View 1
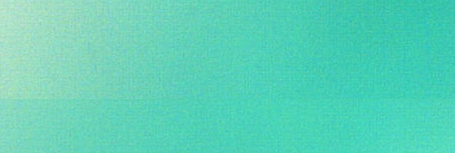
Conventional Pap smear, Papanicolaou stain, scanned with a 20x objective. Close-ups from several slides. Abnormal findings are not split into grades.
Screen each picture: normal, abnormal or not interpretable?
Interpretation: unsuitable for assessment.
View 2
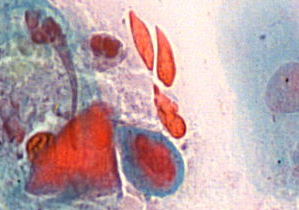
Interpretation: abnormal cells (epithelial cell abnormality).